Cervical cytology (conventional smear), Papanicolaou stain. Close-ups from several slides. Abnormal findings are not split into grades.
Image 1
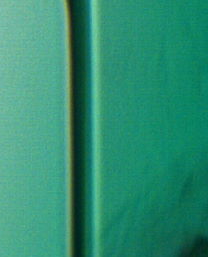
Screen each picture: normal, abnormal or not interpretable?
Interpretation: not interpretable.
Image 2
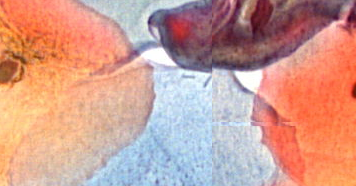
Read as not interpretable.
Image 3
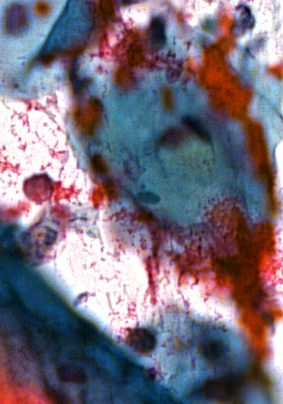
Seen here: normal, NILM.